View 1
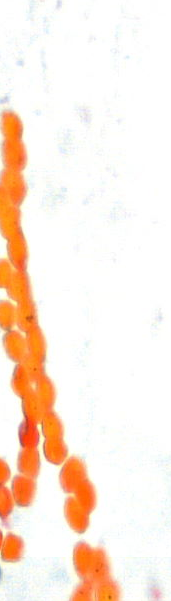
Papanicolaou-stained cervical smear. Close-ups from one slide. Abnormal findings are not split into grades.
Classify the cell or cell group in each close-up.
Seen here: not interpretable.
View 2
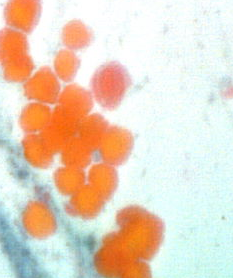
Read as not interpretable.
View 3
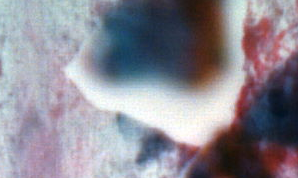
Seen here: not interpretable.
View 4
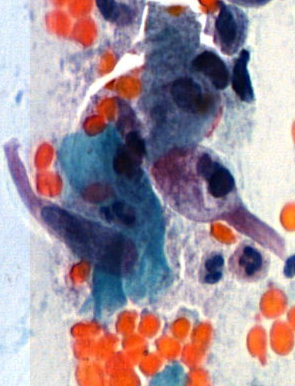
Seen here: abnormal cells (epithelial cell abnormality).
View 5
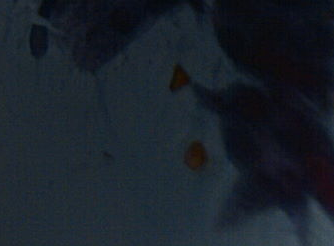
Interpretation: not interpretable.